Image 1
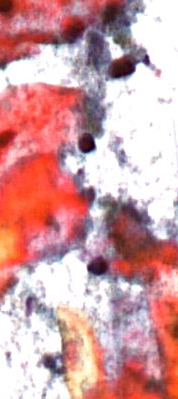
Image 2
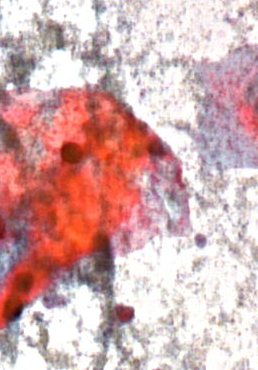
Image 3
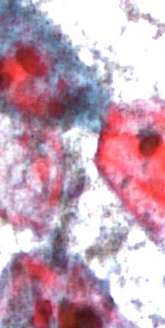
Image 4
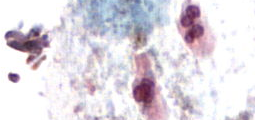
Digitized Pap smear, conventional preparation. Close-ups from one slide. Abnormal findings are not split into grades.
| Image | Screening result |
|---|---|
| 1 | not interpretable |
| 2 | normal cells (NILM) |
| 3 | not interpretable |
| 4 | not interpretable |